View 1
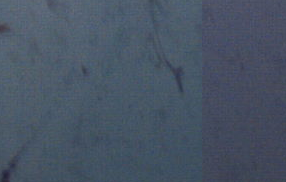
Papanicolaou-stained cervical smear.
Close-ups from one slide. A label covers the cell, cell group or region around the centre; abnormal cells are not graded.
Interpretation: not suitable for evaluation.
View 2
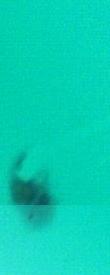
Read as not suitable for evaluation.
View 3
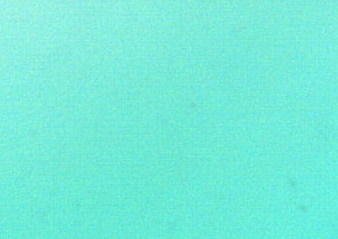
Not suitable for evaluation.
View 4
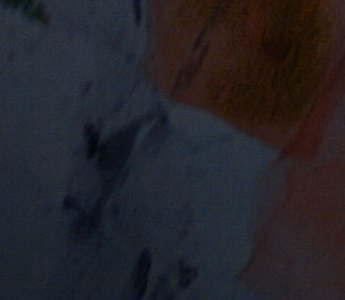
Read as not suitable for evaluation.
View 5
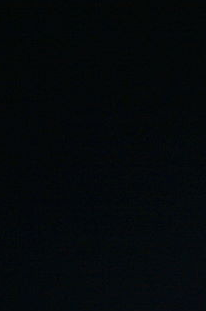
Read as not suitable for evaluation.